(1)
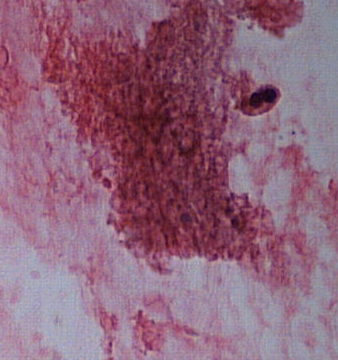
Conventional Pap smear, Papanicolaou stain, scanned with a 20x objective.
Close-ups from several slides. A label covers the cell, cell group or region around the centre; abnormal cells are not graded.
Interpretation: unsuitable for assessment.
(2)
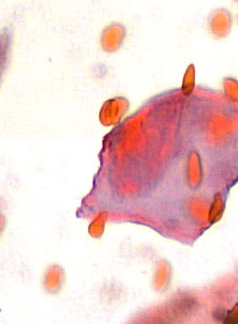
Read as unsuitable for assessment.
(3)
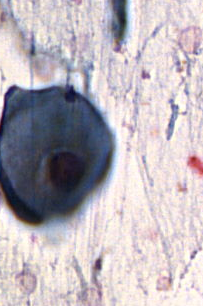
Classified as unsuitable for assessment.
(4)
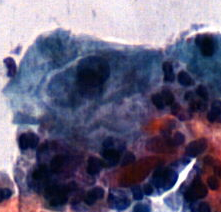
Interpretation: abnormal cells (epithelial cell abnormality).
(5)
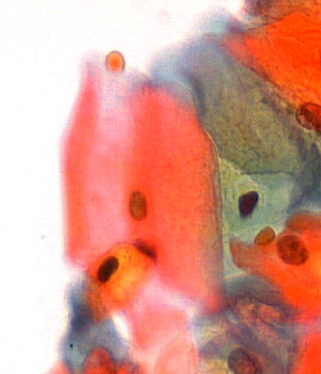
Seen here: normal, NILM.